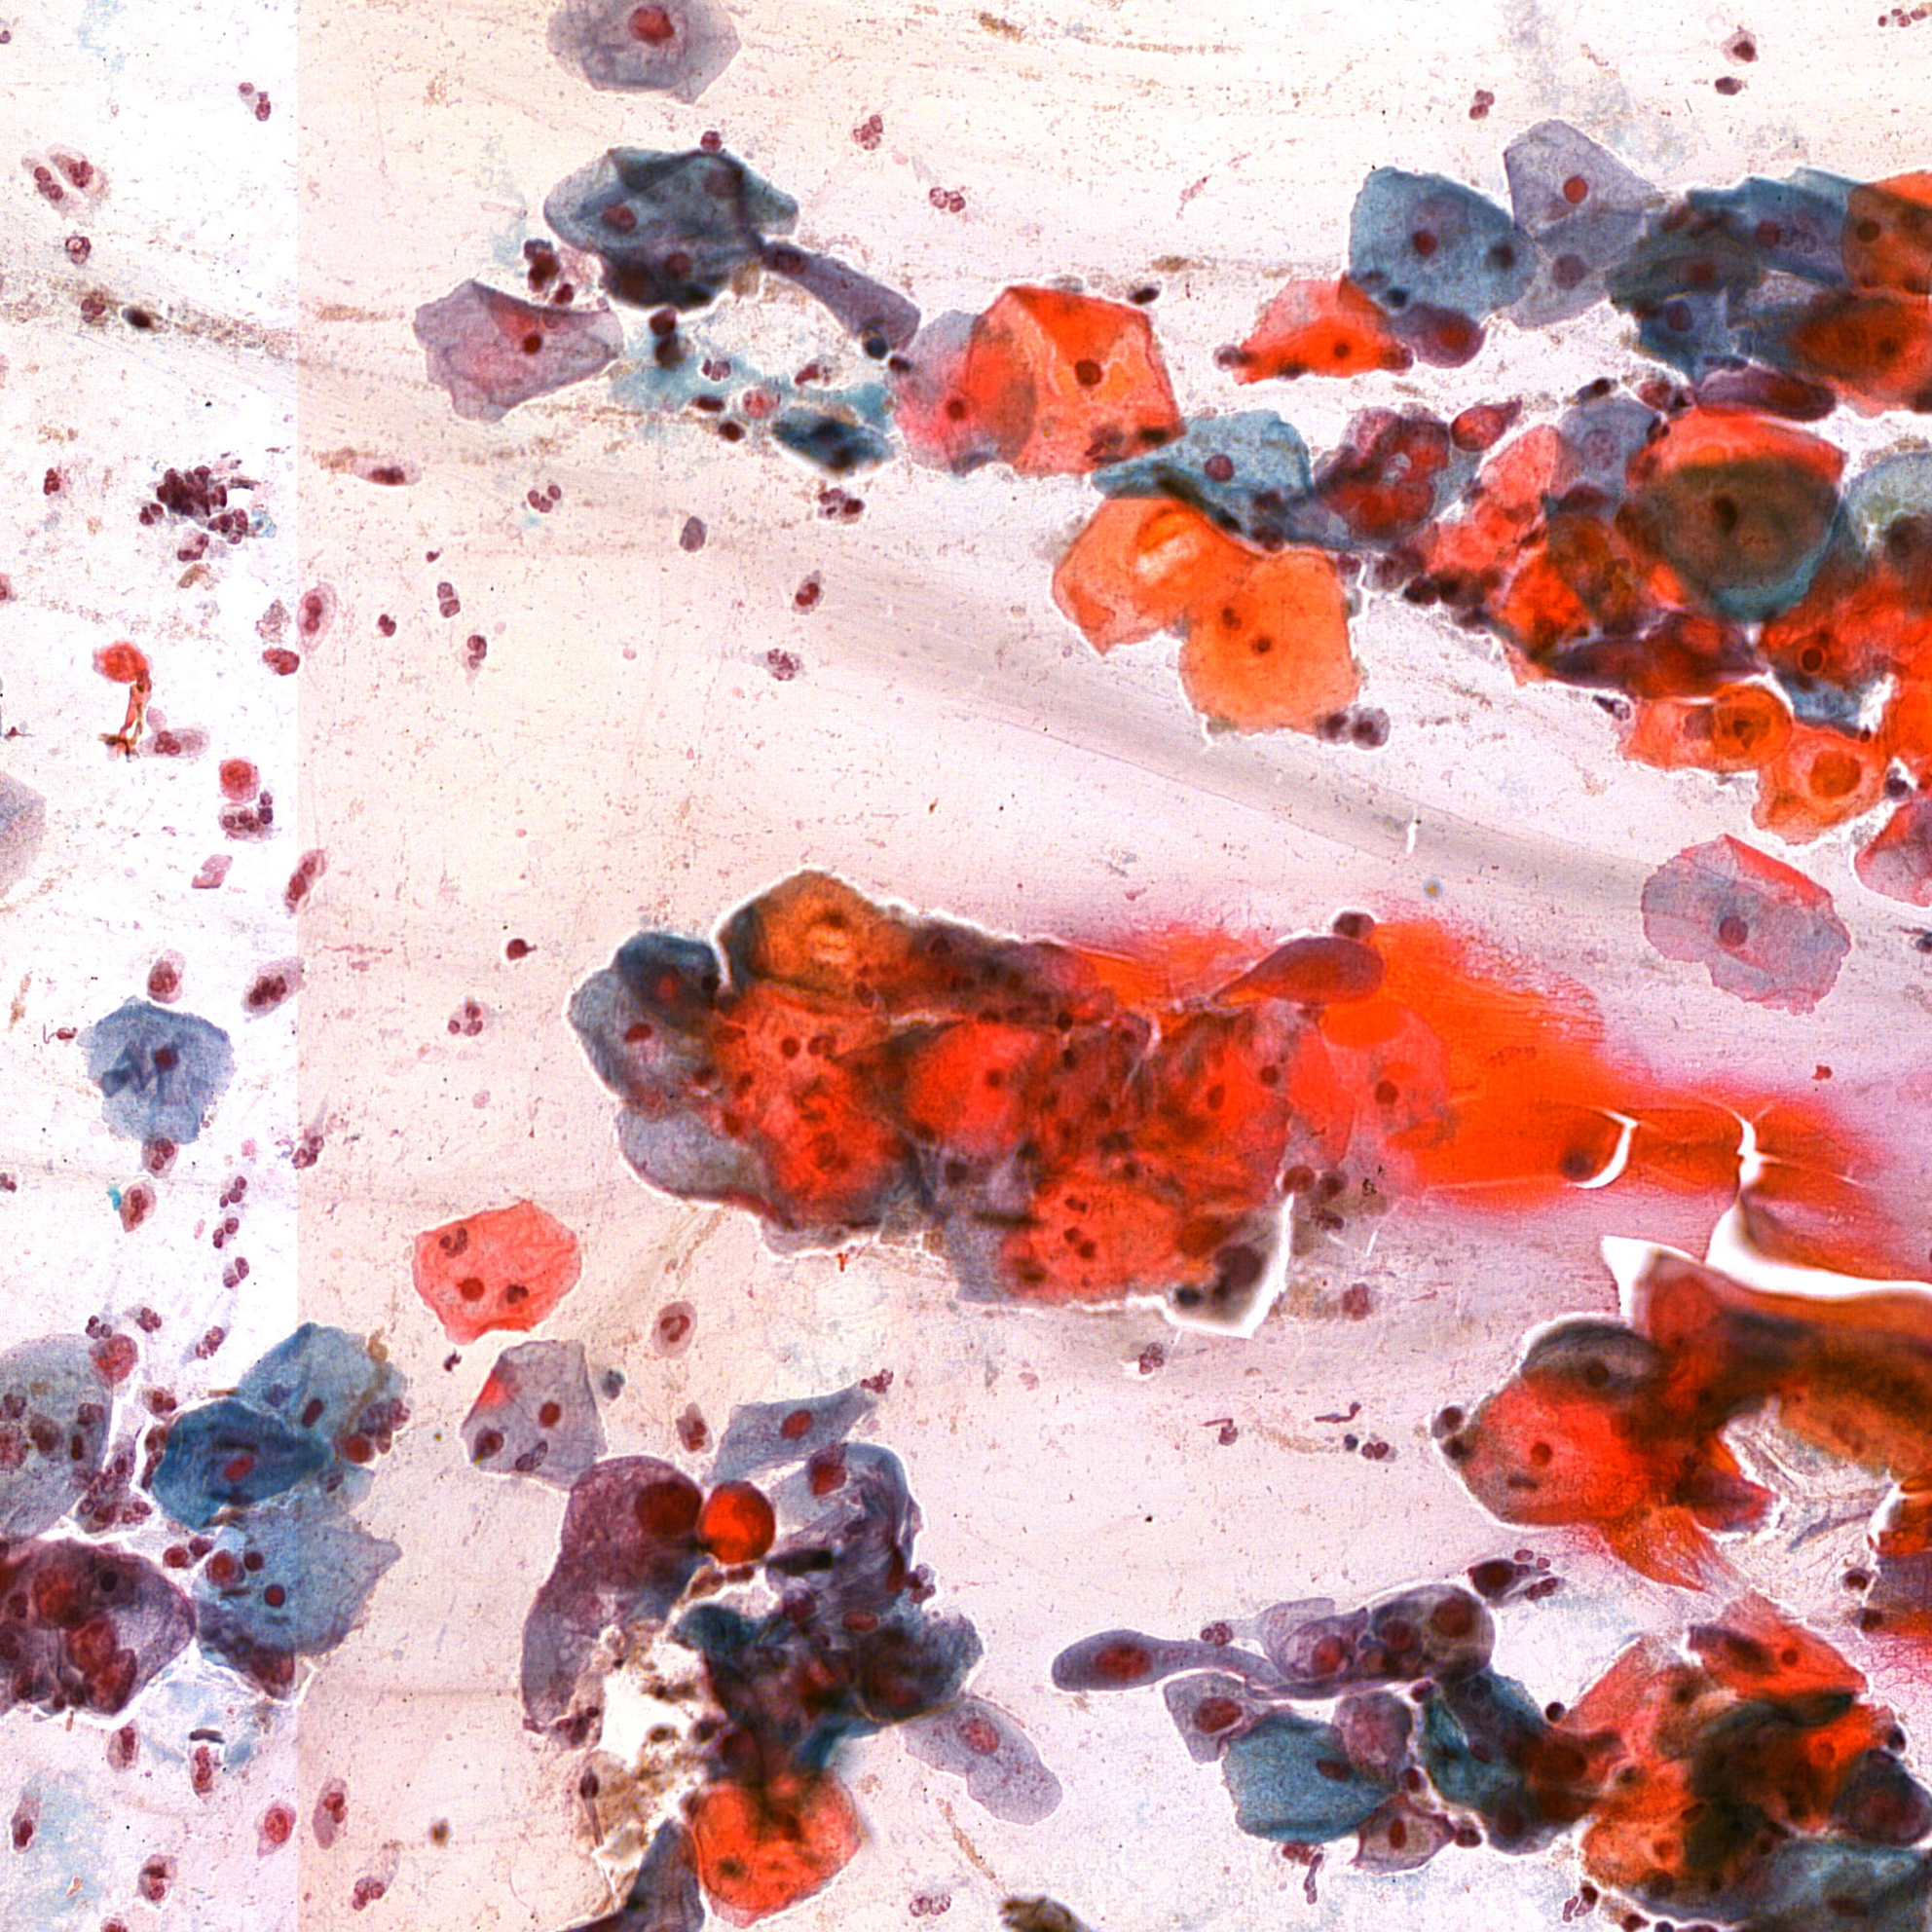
Cervical cytology (conventional smear), Papanicolaou stain.
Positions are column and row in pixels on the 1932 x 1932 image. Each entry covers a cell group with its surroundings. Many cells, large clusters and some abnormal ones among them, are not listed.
Epithelial cell abnormality: column 710, row 1527; column 1295, row 1787
Normal, NILM: column 1627, row 261; column 509, row 347; column 1744, row 921; column 155, row 1076